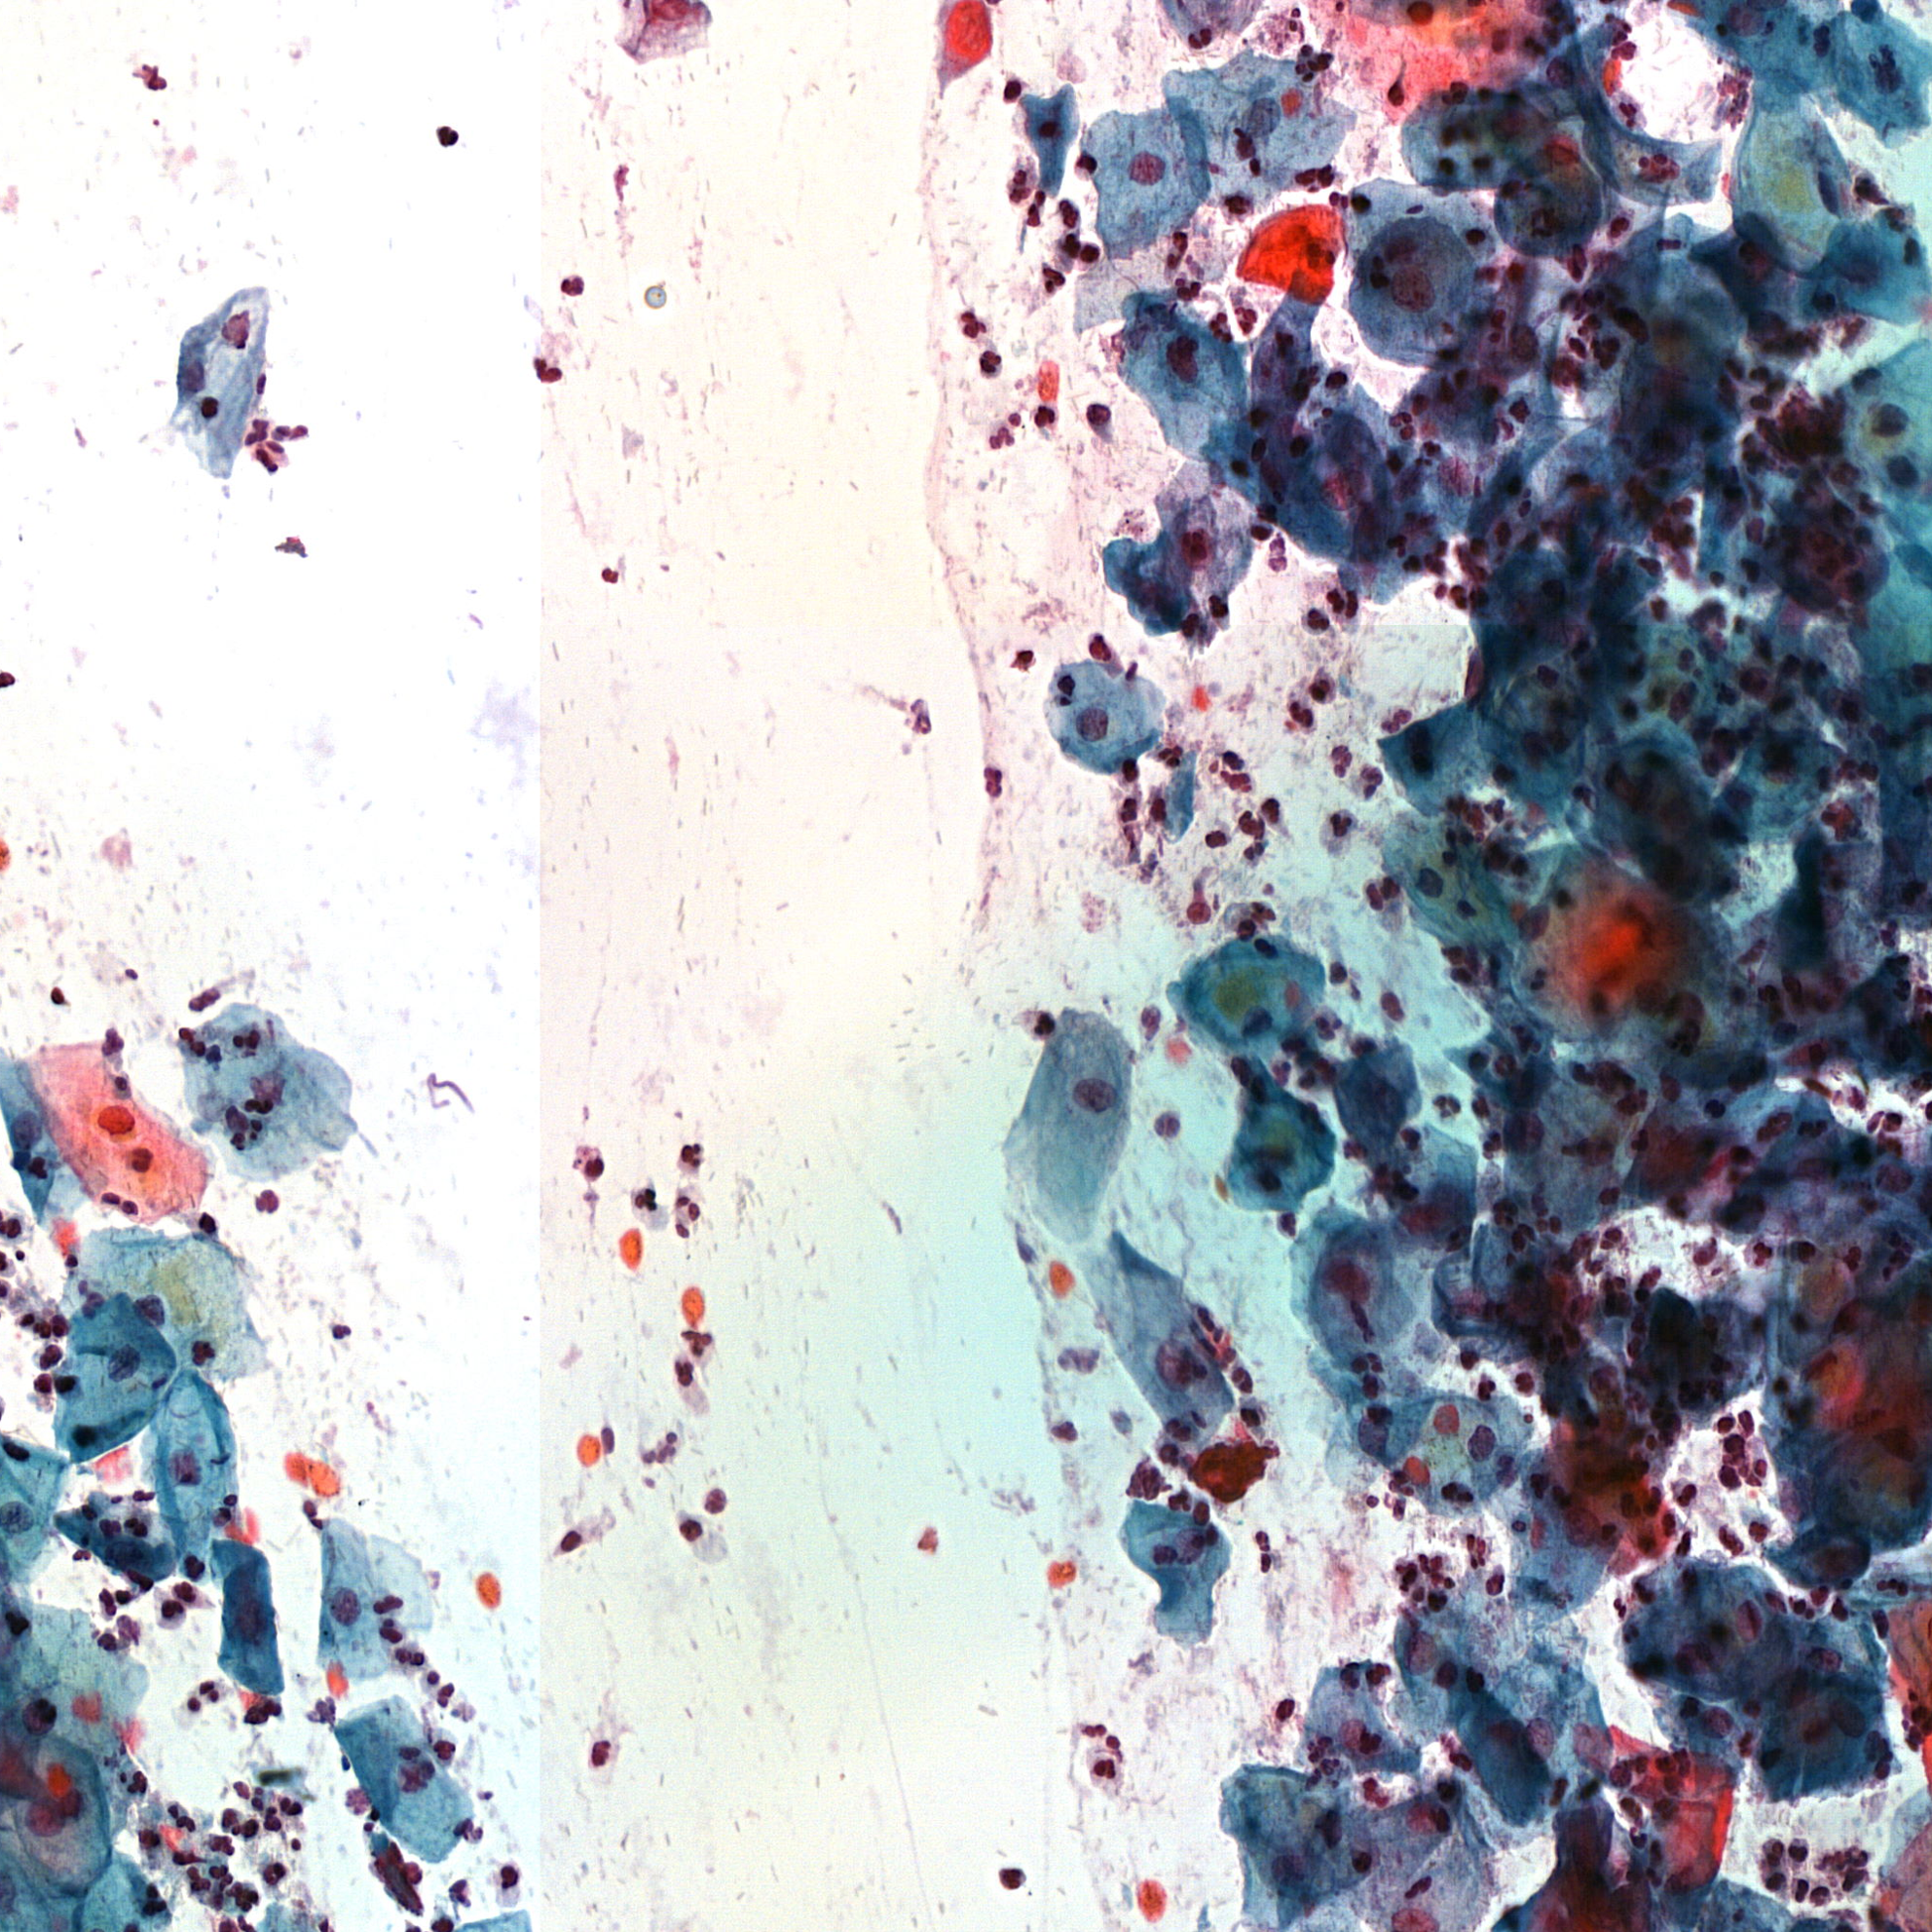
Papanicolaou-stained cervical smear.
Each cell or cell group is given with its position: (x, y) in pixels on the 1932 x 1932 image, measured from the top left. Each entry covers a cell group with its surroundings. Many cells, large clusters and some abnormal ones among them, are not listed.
- (1215, 173): normal cells (NILM)
- (1418, 268): normal cells (NILM)
- (269, 1093): normal cells (NILM)
- (1073, 1121): normal cells (NILM)
- (128, 1126): normal cells (NILM)
- (1166, 1348): abnormal epithelial cells
- (1437, 1450): normal cells (NILM)
- (1171, 1572): normal cells (NILM)
- (380, 1600): normal cells (NILM)
- (407, 1781): normal cells (NILM)
- (1353, 1841): normal cells (NILM)